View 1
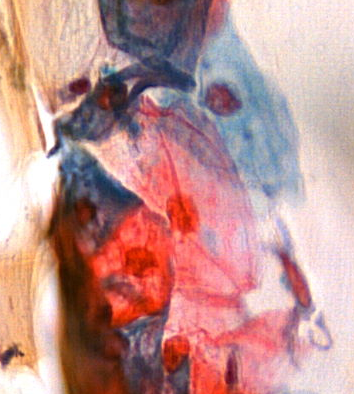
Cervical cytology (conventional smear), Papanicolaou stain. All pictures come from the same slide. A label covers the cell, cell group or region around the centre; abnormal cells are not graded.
{"screening_result": "normal cells (NILM)"}
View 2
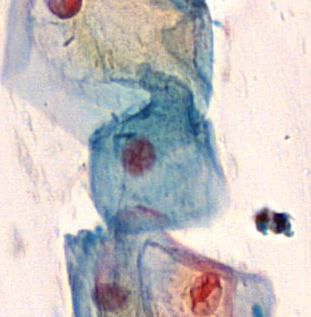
{"screening_result": "normal cells (NILM)"}